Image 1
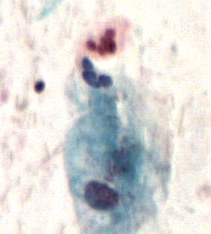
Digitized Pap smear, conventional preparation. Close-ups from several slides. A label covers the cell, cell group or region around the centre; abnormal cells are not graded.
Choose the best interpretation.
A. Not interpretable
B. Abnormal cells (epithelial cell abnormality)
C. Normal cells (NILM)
C. Normal cells (NILM)
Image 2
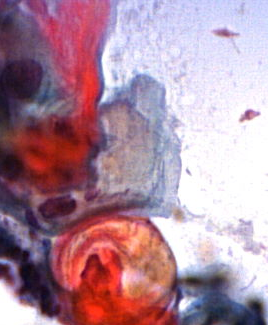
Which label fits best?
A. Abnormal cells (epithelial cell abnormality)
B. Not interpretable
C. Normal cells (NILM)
A. Abnormal cells (epithelial cell abnormality)
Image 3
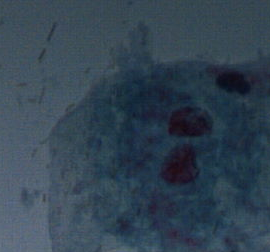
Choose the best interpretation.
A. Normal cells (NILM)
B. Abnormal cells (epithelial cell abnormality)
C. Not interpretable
C. Not interpretable